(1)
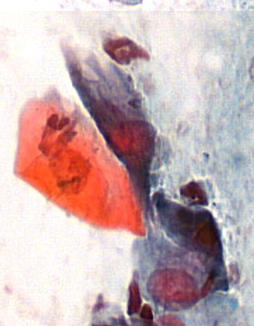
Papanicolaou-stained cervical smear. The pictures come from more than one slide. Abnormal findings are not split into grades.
Interpretation: normal, NILM.
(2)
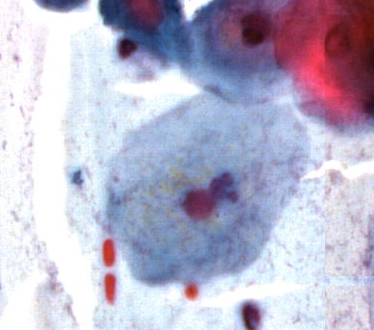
Classified as normal, NILM.
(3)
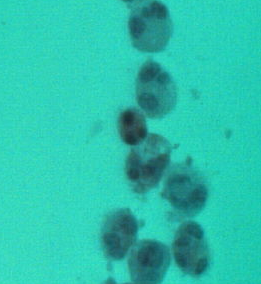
Interpretation: not suitable for evaluation.
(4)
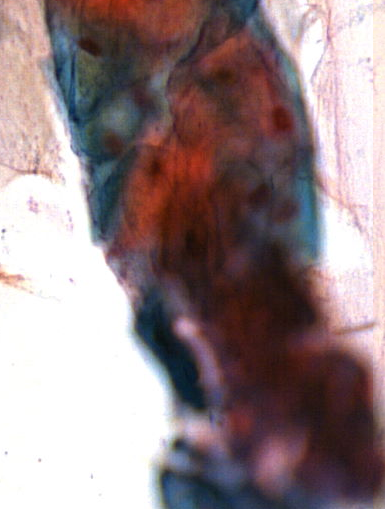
Read as normal, NILM.
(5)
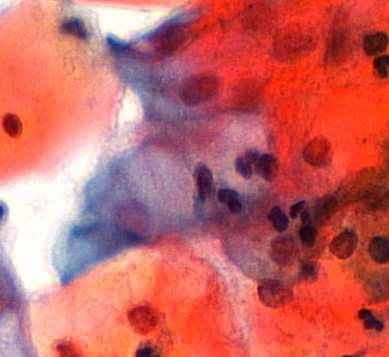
Read as normal, NILM.